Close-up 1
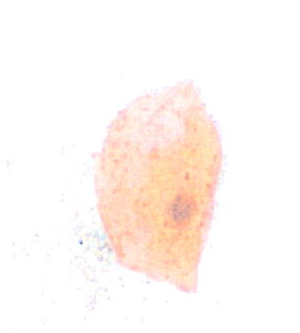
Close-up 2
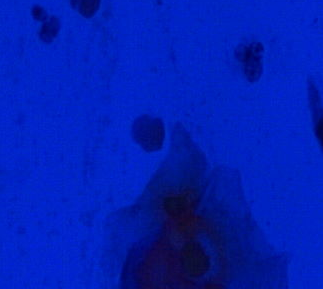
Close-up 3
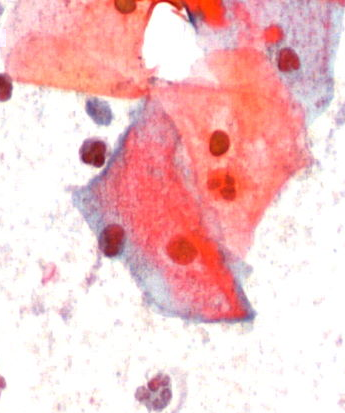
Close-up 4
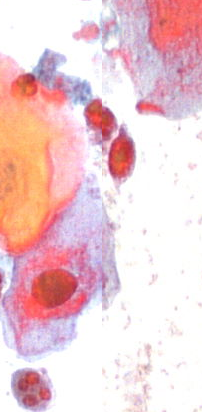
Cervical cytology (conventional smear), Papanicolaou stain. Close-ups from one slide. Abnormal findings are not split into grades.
Close-up 1: not suitable for evaluation
Close-up 2: not suitable for evaluation
Close-up 3: no epithelial abnormality (NILM)
Close-up 4: epithelial cell abnormality